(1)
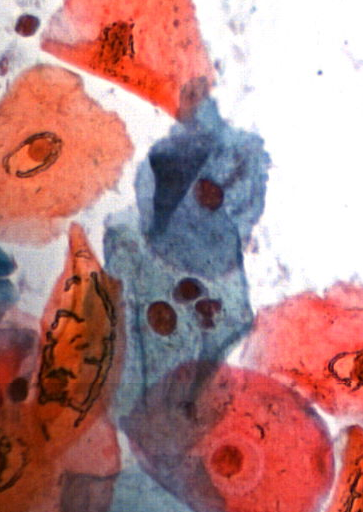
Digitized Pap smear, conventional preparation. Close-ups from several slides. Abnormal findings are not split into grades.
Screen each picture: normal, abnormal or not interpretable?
Read as normal cells (NILM).
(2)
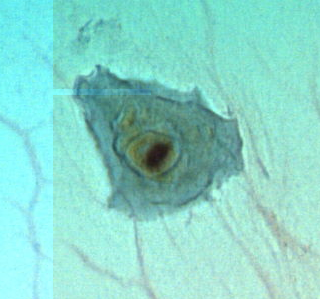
Interpretation: normal cells (NILM).
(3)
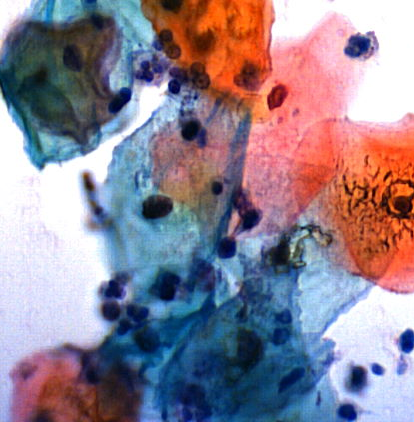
Read as normal cells (NILM).
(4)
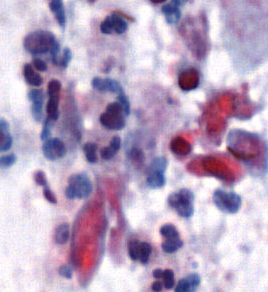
Interpretation: not interpretable.
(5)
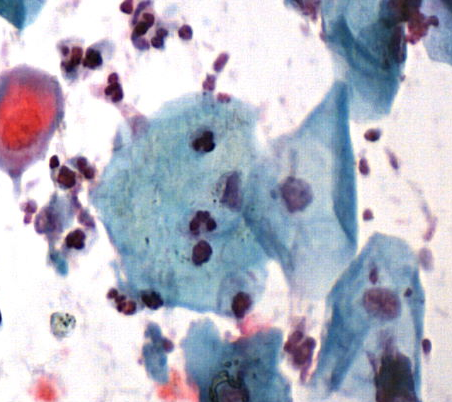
Interpretation: normal cells (NILM).
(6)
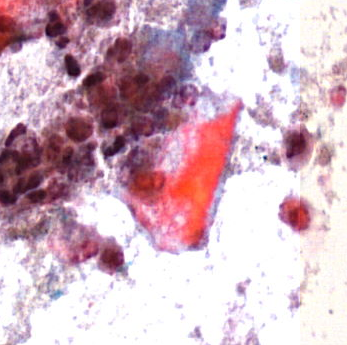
Classified as not interpretable.
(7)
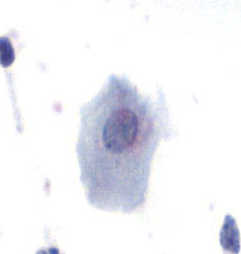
Seen here: normal cells (NILM).
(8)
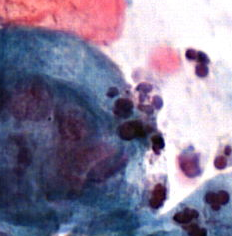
Abnormal cells (epithelial cell abnormality).